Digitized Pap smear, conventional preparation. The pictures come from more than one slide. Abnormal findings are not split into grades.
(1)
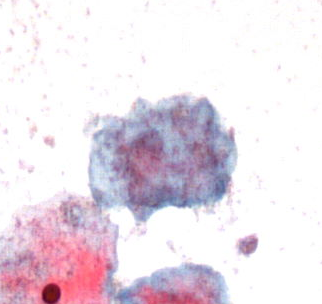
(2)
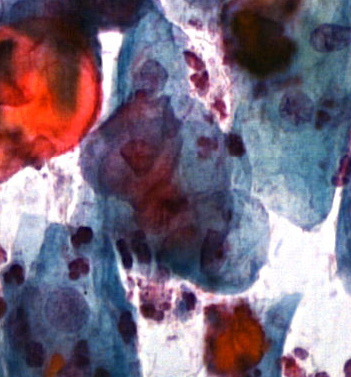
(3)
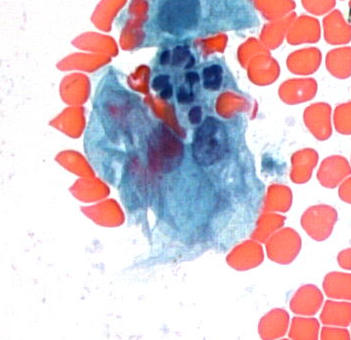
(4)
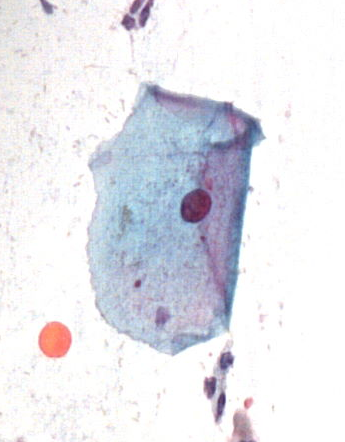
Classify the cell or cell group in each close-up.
Image 1: not interpretable
Image 2: abnormal cells (epithelial cell abnormality)
Image 3: abnormal cells (epithelial cell abnormality)
Image 4: normal, NILM